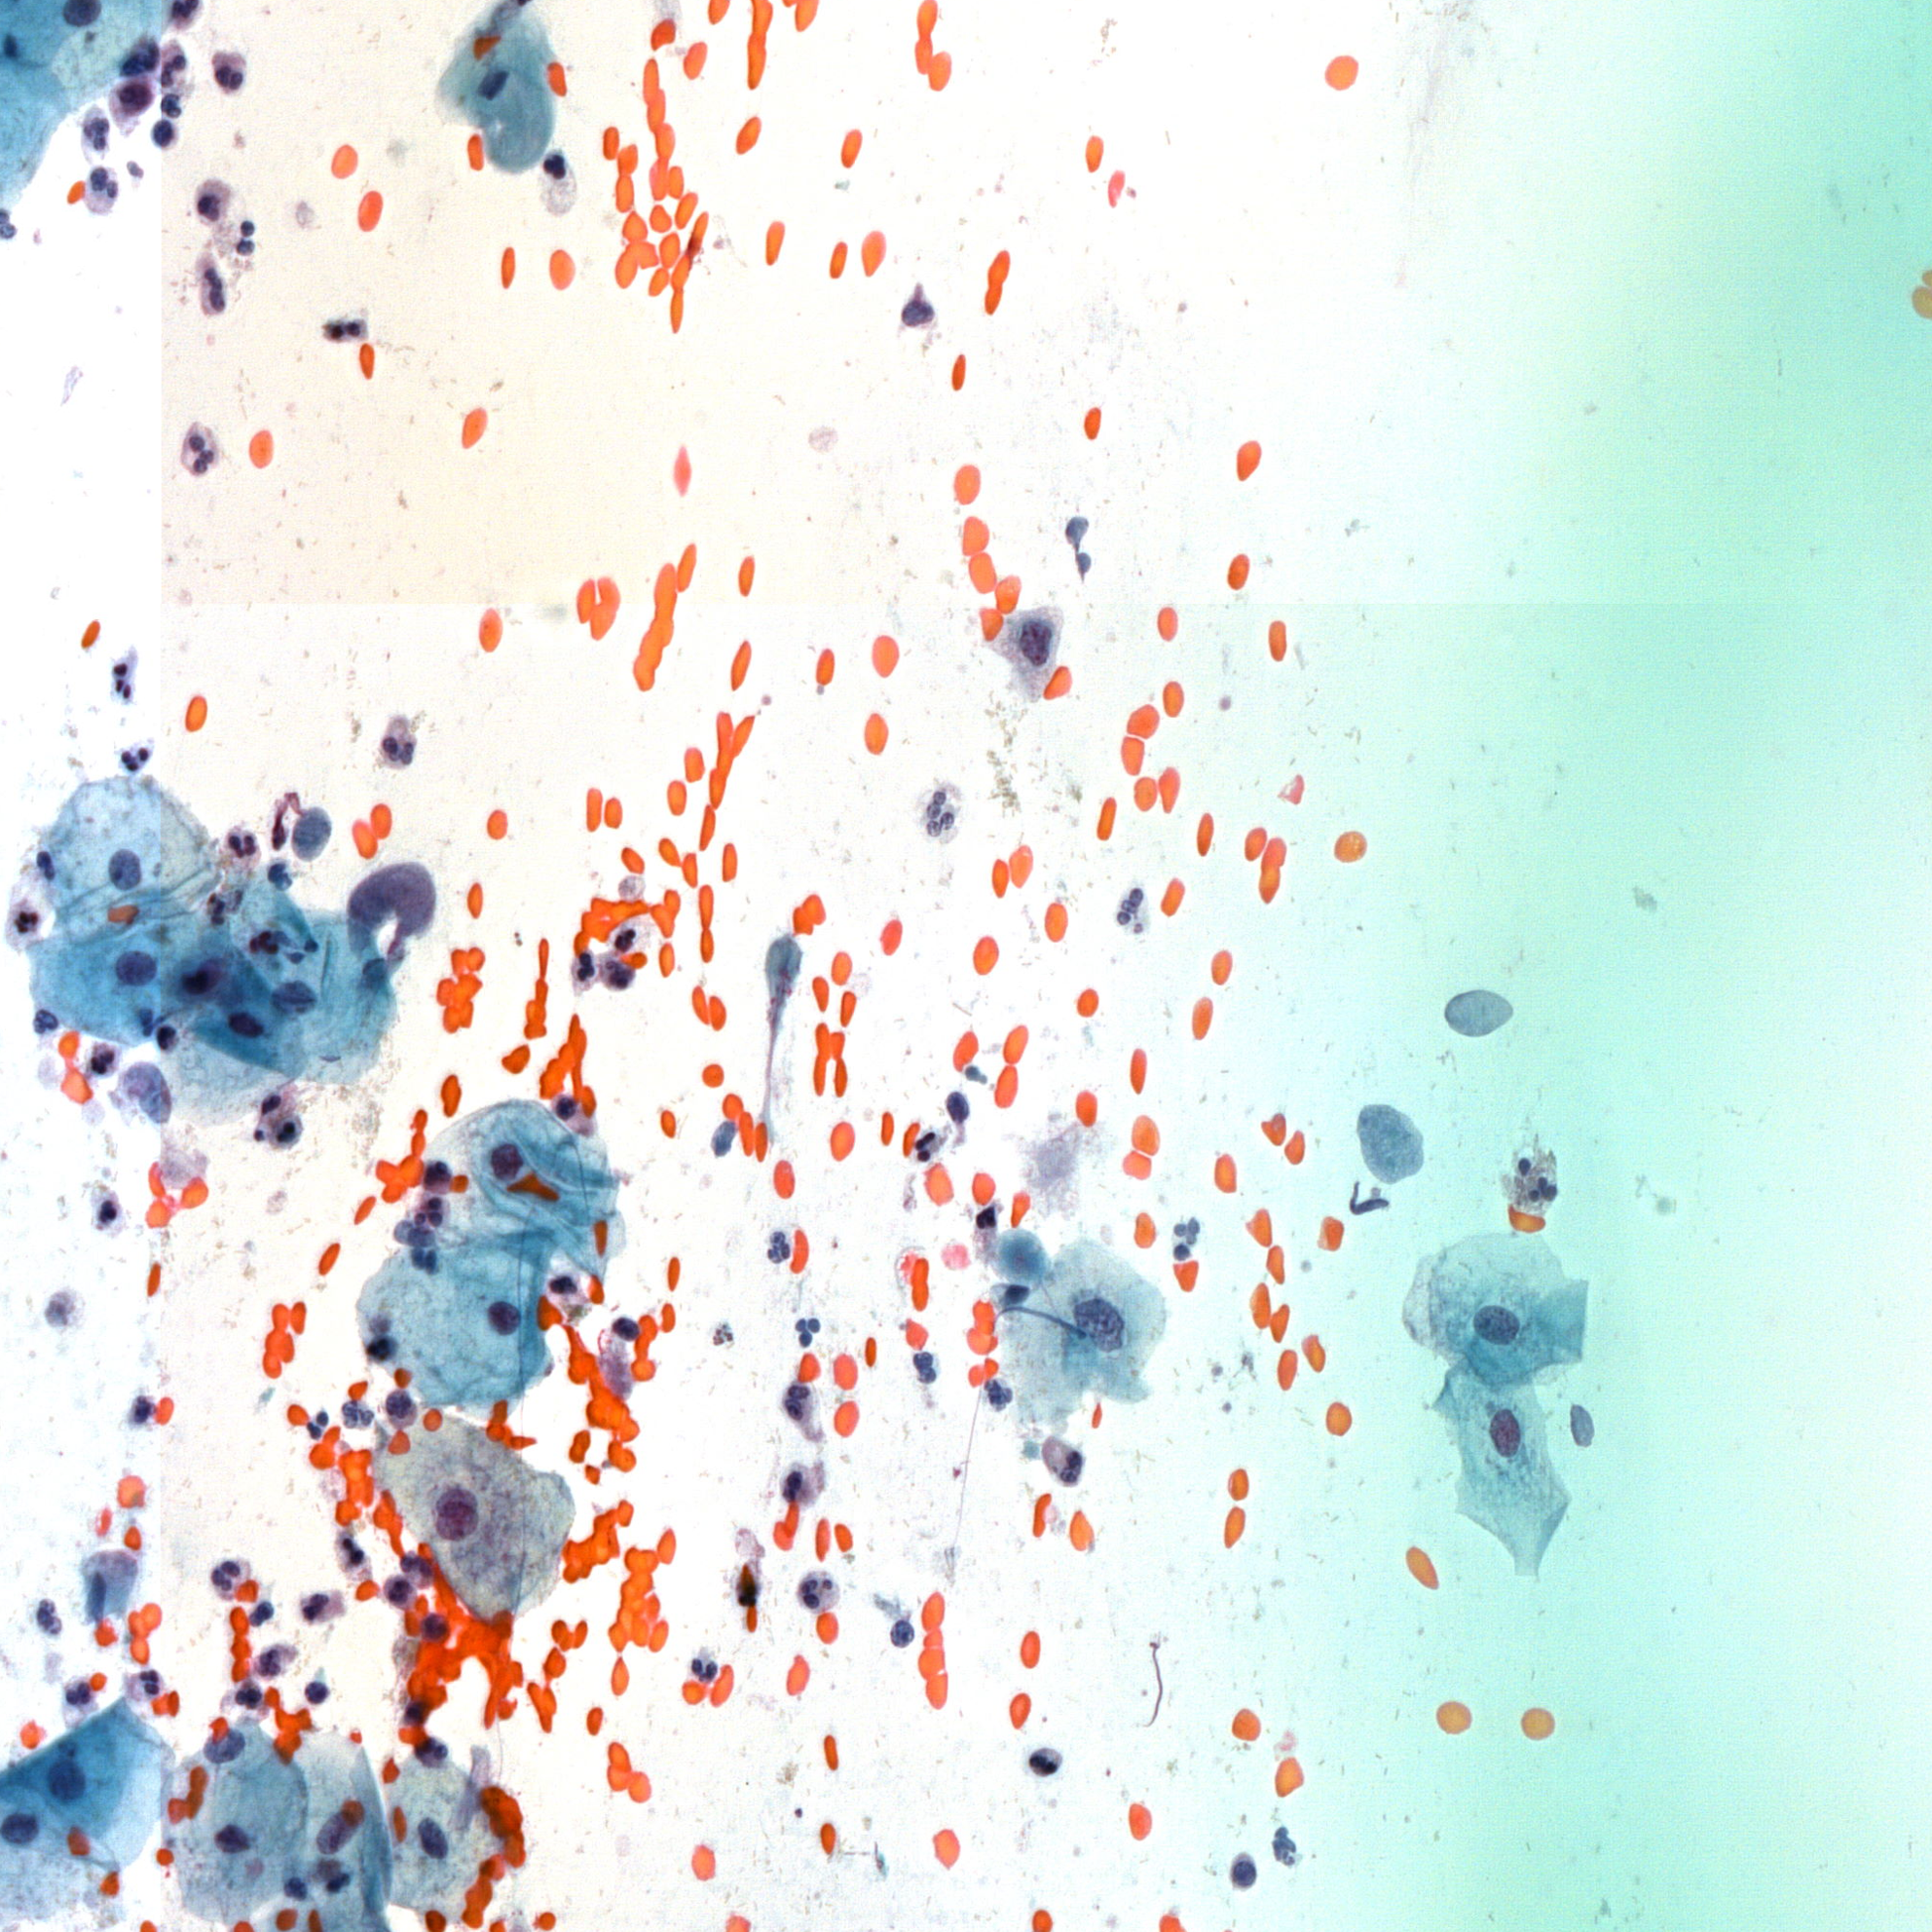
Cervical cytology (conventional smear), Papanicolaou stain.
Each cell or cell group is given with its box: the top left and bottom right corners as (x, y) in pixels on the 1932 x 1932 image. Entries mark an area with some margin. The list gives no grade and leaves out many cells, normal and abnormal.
Abnormal epithelial cells: (910, 1155), (1250, 1507)
Normal cells (NILM): (252, 1369), (669, 1640)